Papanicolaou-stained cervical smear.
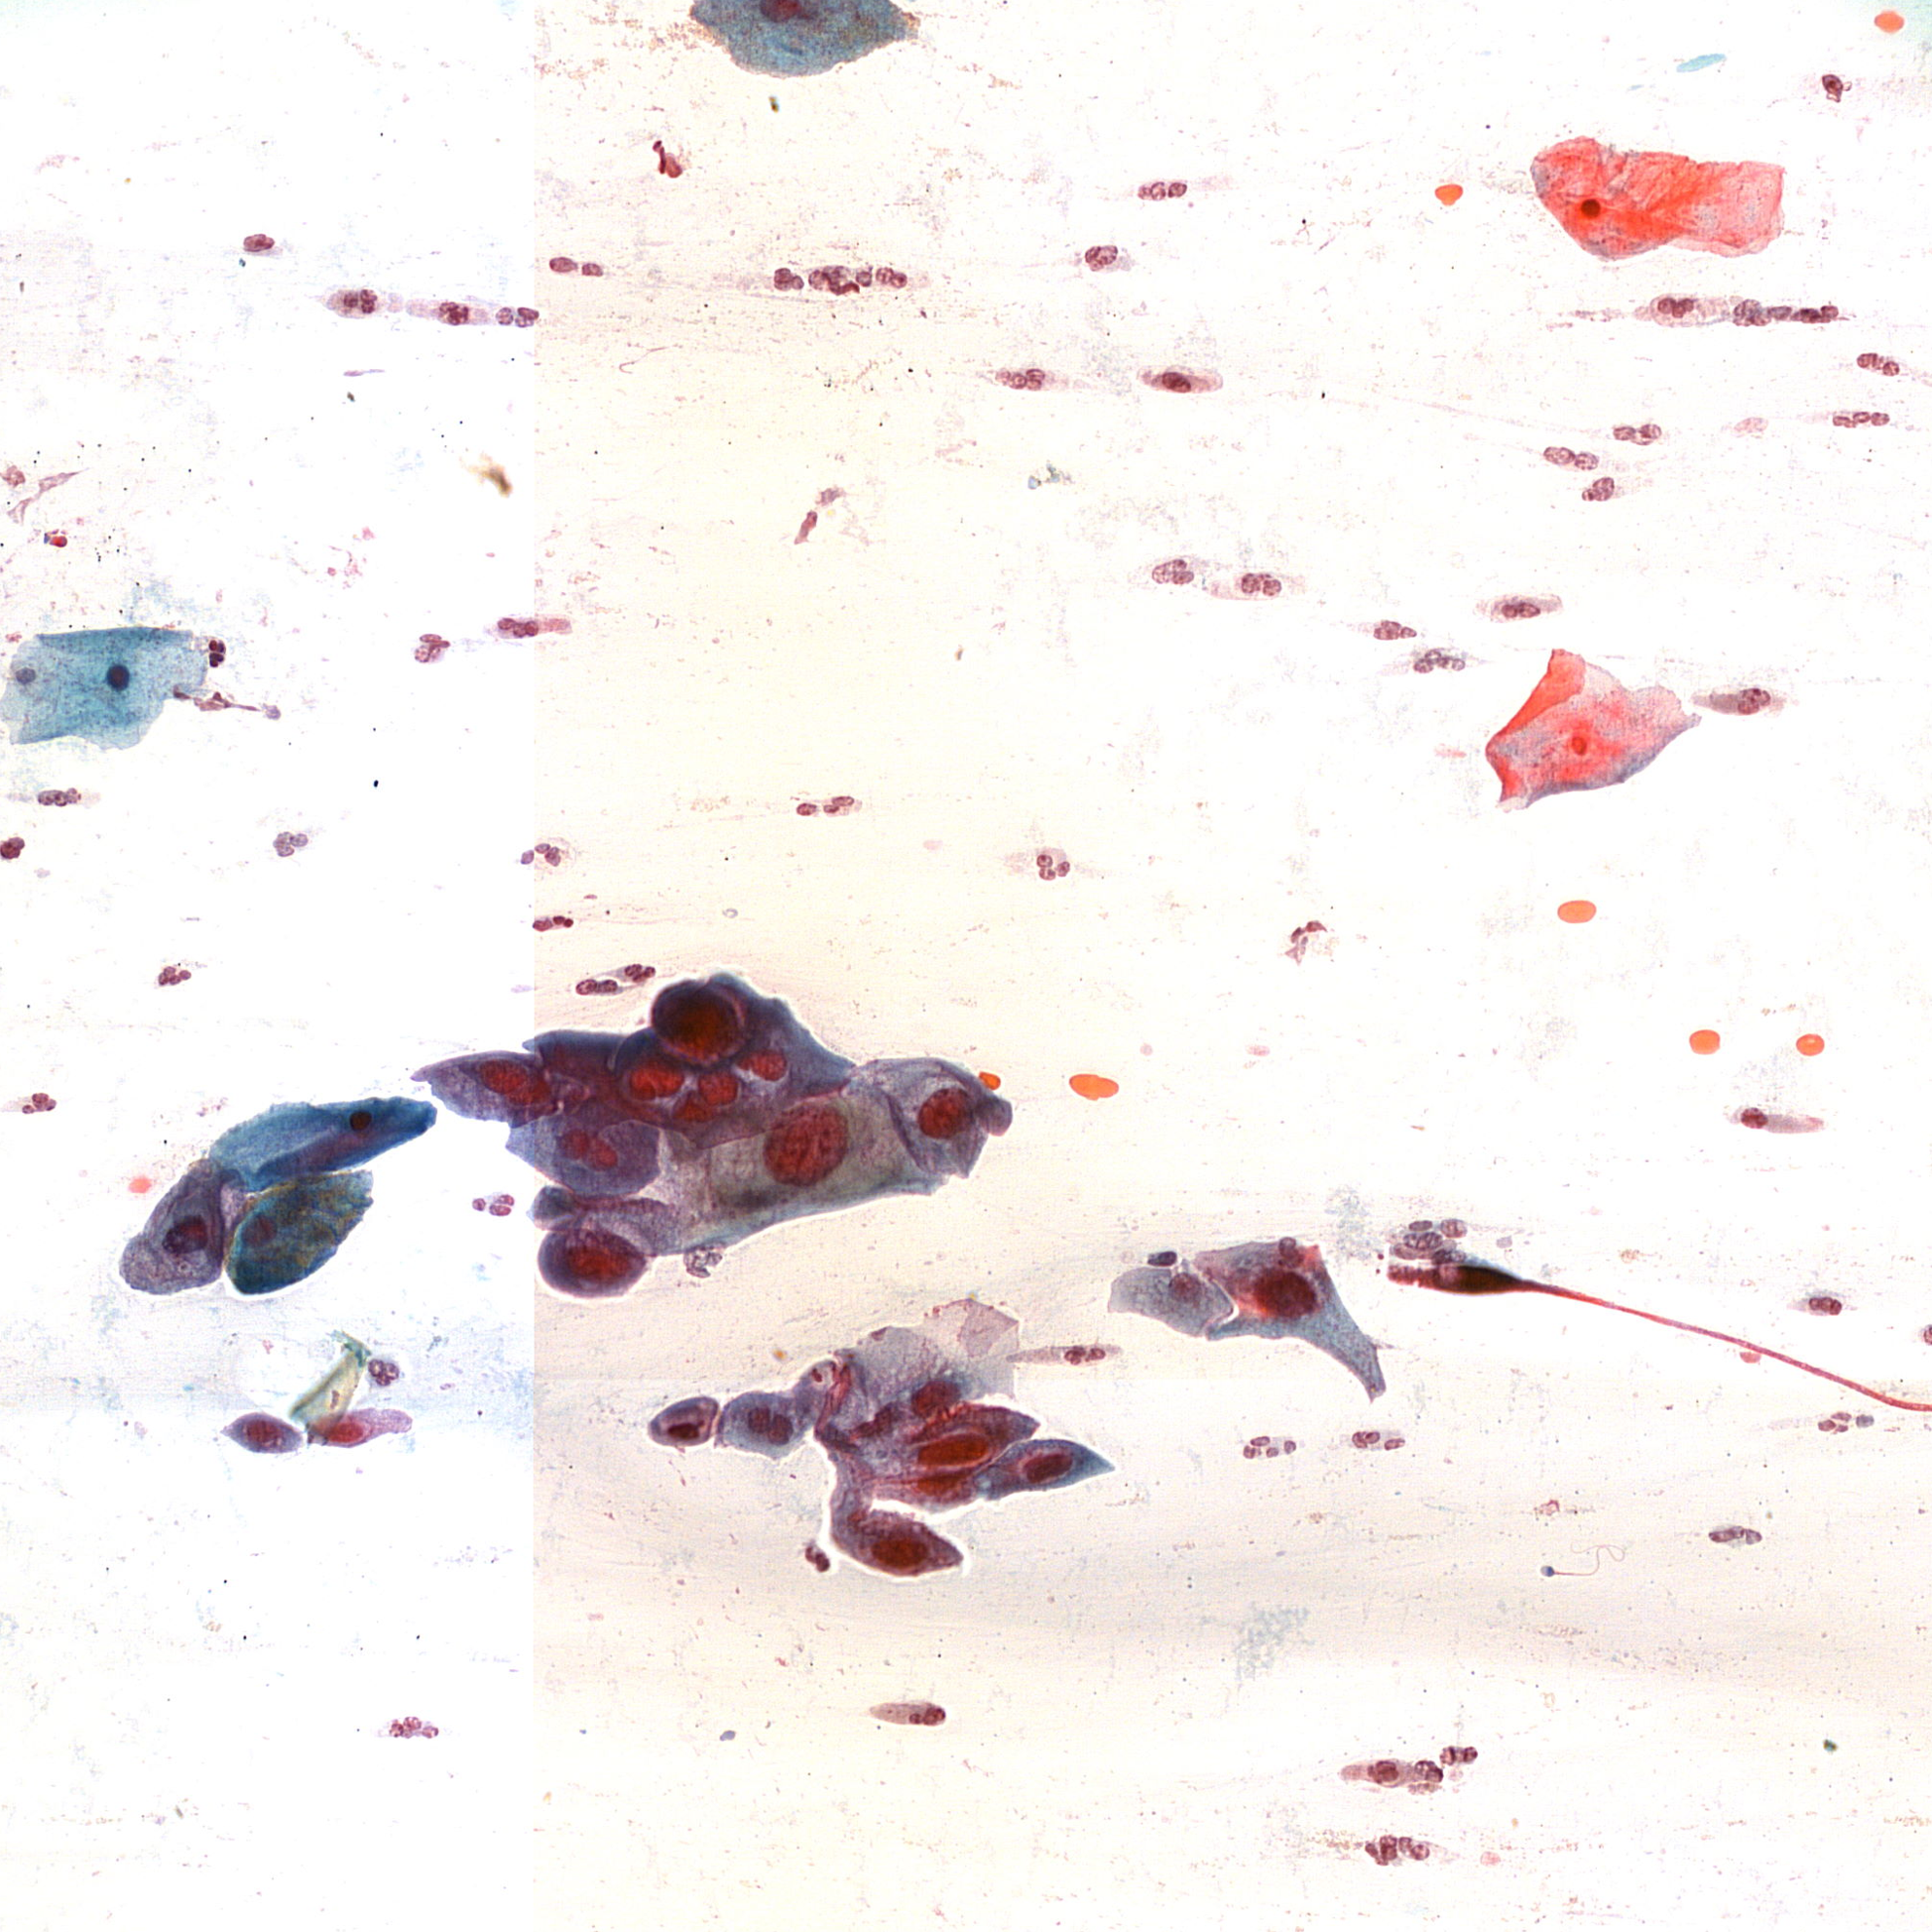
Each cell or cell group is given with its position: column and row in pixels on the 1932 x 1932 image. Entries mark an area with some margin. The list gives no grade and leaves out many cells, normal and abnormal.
1. Normal cells (NILM): column 1630, row 211
2. Normal cells (NILM): column 128, row 682
3. Normal cells (NILM): column 1577, row 735
4. Abnormal epithelial cells: column 971, row 1102
5. Abnormal epithelial cells: column 848, row 1126
6. Abnormal epithelial cells: column 230, row 1189
7. Abnormal epithelial cells: column 1222, row 1294
8. Abnormal epithelial cells: column 957, row 1461